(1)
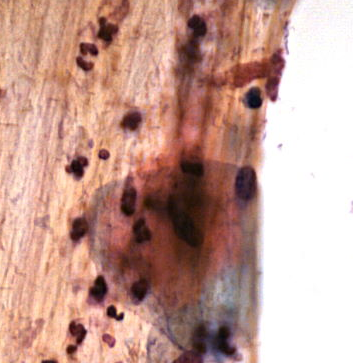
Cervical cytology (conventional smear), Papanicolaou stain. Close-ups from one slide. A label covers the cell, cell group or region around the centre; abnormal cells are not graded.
Screening result: not suitable for evaluation
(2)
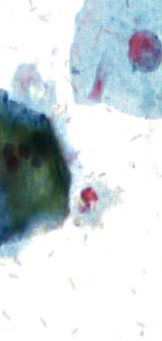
Screening result: not suitable for evaluation
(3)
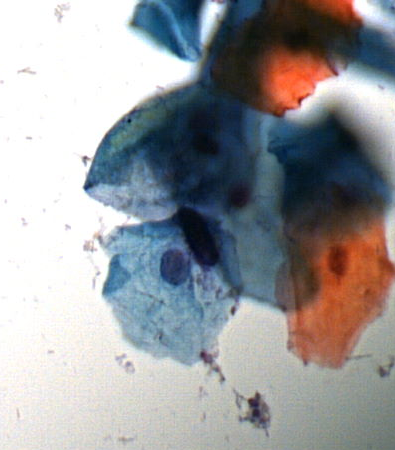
Screening result: not suitable for evaluation